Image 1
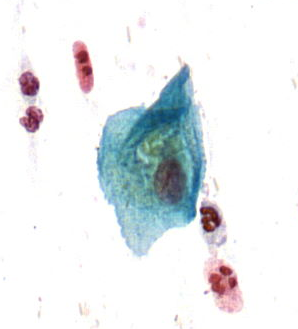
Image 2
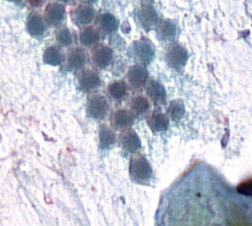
Digitized Pap smear, conventional preparation.
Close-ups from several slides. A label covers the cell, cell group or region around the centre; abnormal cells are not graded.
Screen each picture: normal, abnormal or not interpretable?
Image 1: negative for intraepithelial lesion or malignancy (NILM)
Image 2: not suitable for evaluation